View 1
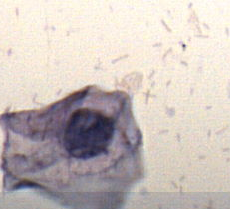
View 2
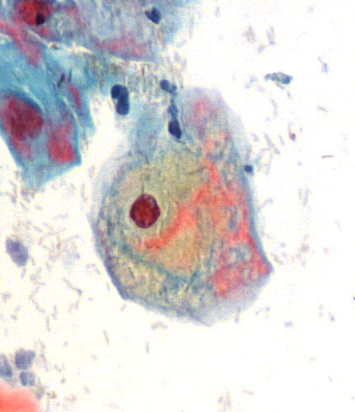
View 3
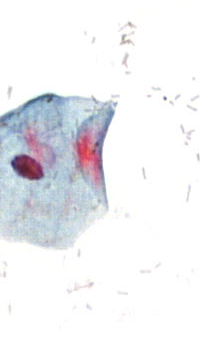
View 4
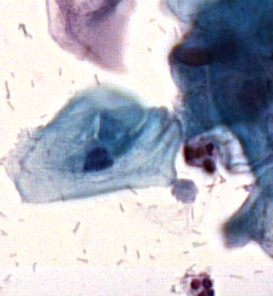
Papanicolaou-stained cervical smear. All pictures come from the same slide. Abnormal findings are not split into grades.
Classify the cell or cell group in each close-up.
View 1: epithelial cell abnormality
View 2: normal, NILM
View 3: unsuitable for assessment
View 4: normal, NILM